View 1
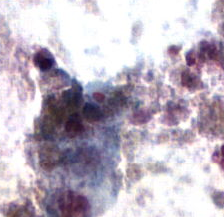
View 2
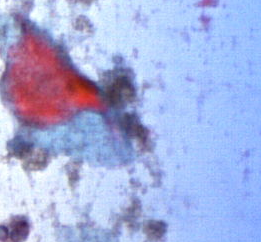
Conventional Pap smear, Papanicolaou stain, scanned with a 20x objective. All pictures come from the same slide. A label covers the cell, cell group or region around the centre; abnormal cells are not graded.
{"view_1": "not interpretable", "view_2": "not interpretable"}